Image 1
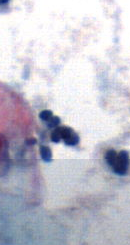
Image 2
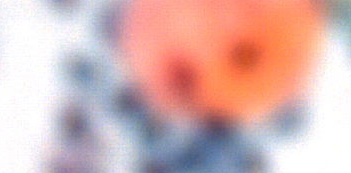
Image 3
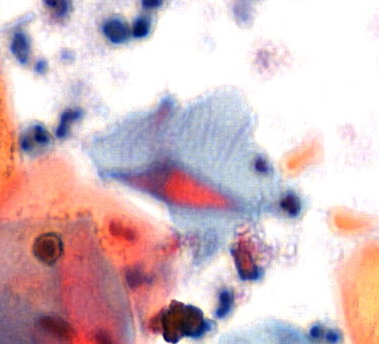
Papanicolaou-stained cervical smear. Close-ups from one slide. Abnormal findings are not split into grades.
Image 1: not interpretable
Image 2: not interpretable
Image 3: not interpretable